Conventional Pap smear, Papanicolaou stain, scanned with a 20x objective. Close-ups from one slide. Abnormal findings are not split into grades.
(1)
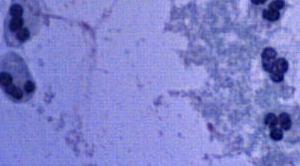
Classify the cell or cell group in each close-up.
Interpretation: not suitable for evaluation.
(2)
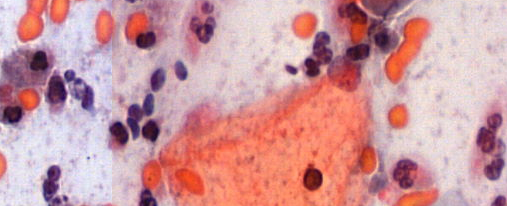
Not suitable for evaluation.
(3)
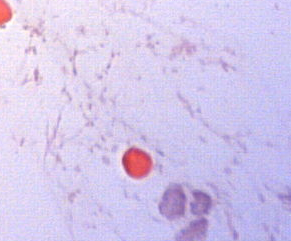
Seen here: not suitable for evaluation.
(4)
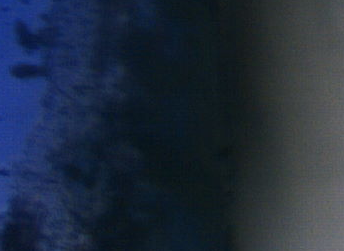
Read as not suitable for evaluation.